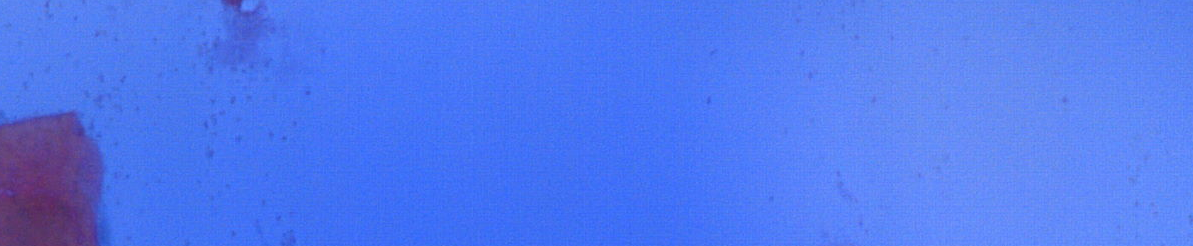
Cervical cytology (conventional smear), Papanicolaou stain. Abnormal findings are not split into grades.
Interpretation: not interpretable.